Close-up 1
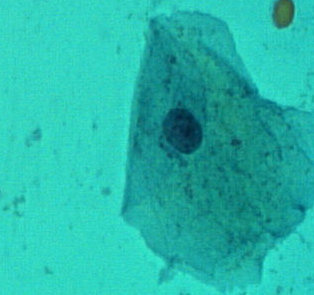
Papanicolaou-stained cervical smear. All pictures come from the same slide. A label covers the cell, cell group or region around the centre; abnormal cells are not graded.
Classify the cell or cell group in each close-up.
Interpretation: normal cells (NILM).
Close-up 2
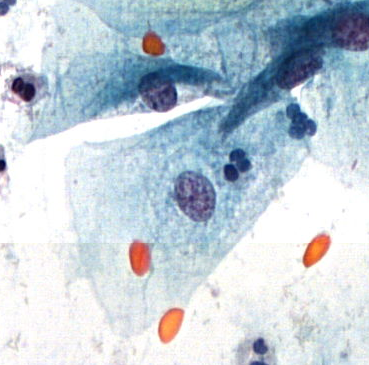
Classified as normal cells (NILM).
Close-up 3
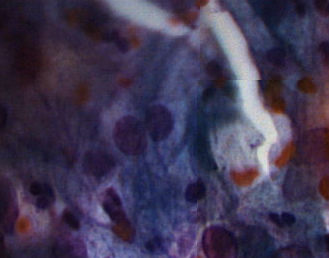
Classified as normal cells (NILM).